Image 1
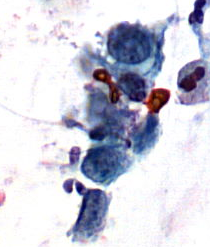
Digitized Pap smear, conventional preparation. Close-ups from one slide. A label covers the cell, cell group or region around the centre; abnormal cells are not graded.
Seen here: normal cells (NILM).
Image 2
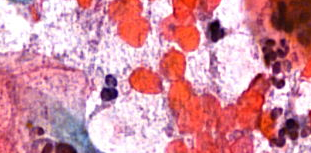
Not suitable for evaluation.
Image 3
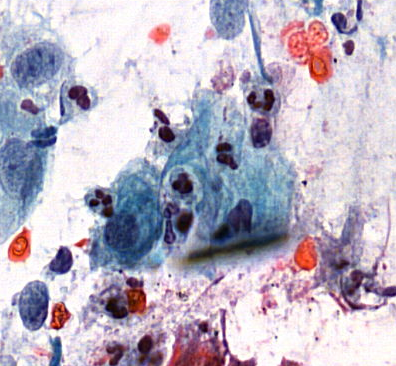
Read as normal cells (NILM).
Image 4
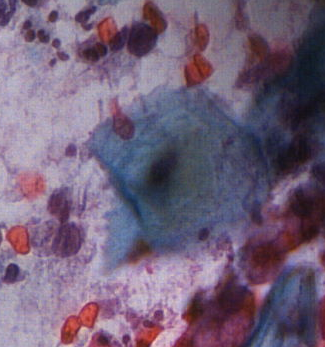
Seen here: not suitable for evaluation.
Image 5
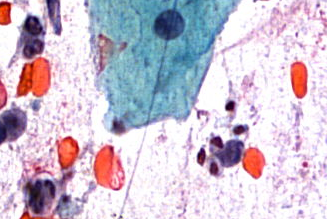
Interpretation: not suitable for evaluation.
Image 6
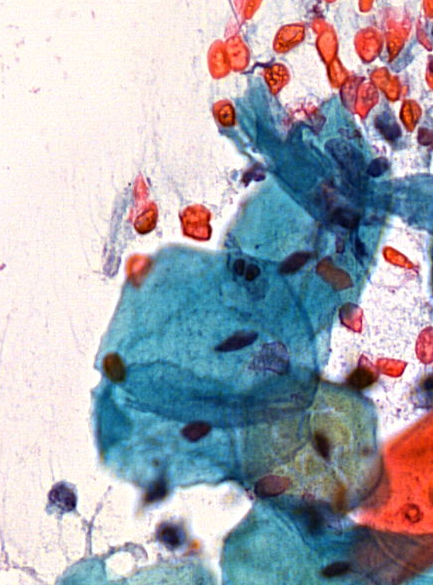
Classified as normal cells (NILM).